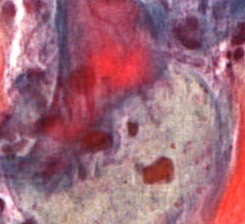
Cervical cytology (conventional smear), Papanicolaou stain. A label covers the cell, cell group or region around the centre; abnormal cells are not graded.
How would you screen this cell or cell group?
Classified as no epithelial abnormality (NILM).